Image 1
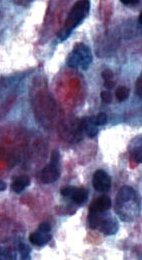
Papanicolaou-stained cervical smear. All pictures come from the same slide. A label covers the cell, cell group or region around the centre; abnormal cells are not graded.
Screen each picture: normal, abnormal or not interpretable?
Interpretation: not suitable for evaluation.
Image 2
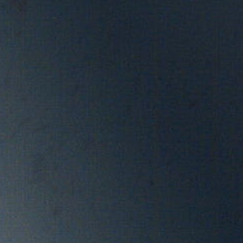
Classified as not suitable for evaluation.
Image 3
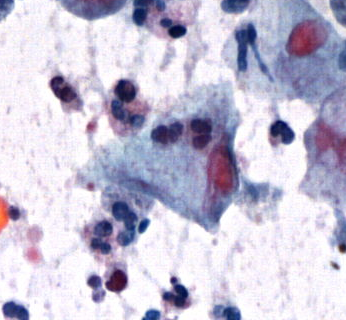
Classified as not suitable for evaluation.
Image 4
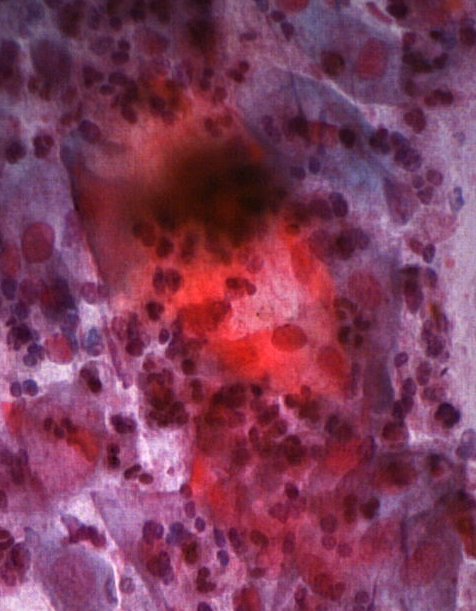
Not suitable for evaluation.
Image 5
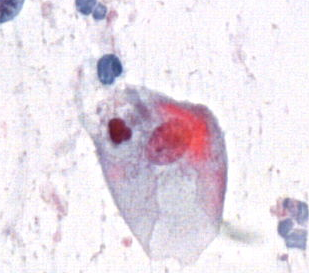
Classified as normal, NILM.